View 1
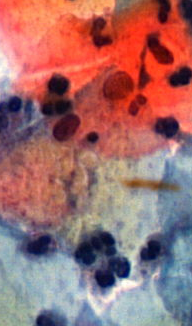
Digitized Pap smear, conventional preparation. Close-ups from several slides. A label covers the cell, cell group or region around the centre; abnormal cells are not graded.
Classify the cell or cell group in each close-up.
Read as not suitable for evaluation.
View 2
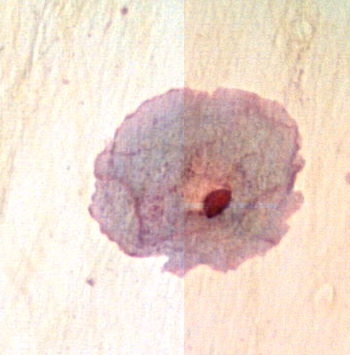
Read as negative for intraepithelial lesion or malignancy (NILM).
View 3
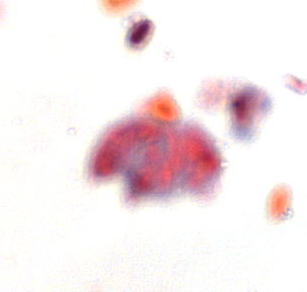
Classified as not suitable for evaluation.
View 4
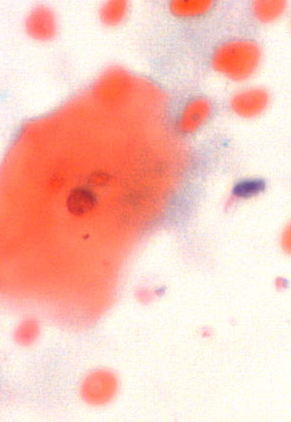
Classified as negative for intraepithelial lesion or malignancy (NILM).